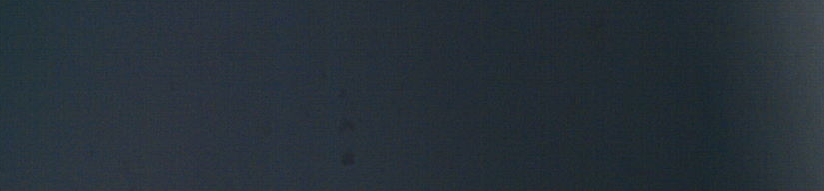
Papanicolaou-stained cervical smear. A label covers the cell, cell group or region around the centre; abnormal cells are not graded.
Classified as not suitable for evaluation.